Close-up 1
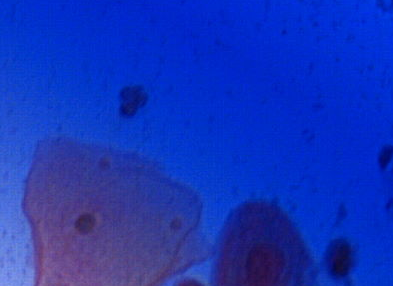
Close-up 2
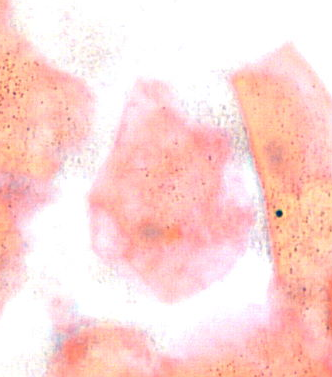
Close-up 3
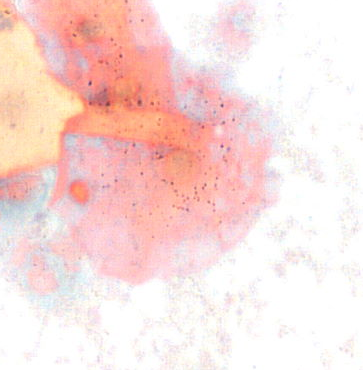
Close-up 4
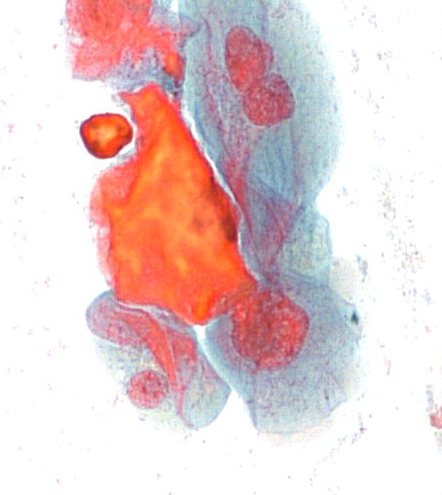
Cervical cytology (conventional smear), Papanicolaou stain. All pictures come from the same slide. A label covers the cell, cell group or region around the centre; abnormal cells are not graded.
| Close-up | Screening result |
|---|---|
| 1 | unsuitable for assessment |
| 2 | unsuitable for assessment |
| 3 | unsuitable for assessment |
| 4 | abnormal epithelial cells |